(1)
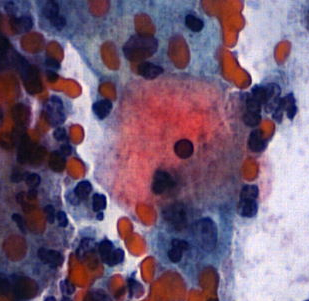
Papanicolaou-stained cervical smear.
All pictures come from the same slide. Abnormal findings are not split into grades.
Interpretation: no epithelial abnormality (NILM).
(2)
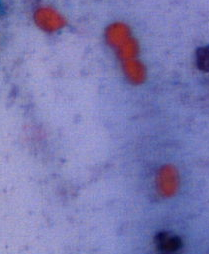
Seen here: not interpretable.
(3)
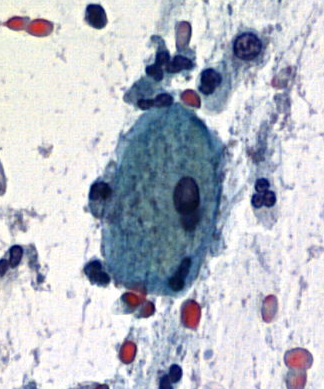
No epithelial abnormality (NILM).